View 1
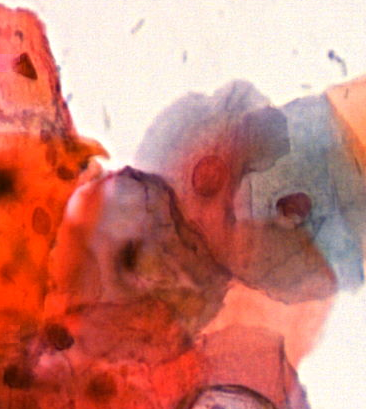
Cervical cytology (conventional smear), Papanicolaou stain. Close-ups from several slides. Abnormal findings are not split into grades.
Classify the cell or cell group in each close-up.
Classified as negative for intraepithelial lesion or malignancy (NILM).
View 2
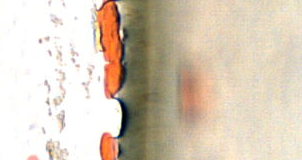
Interpretation: unsuitable for assessment.
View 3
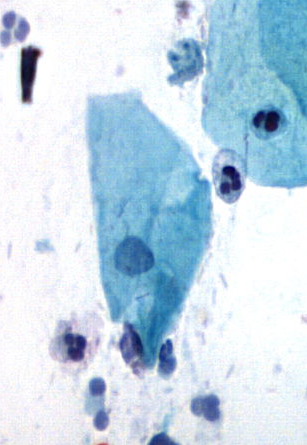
Interpretation: negative for intraepithelial lesion or malignancy (NILM).
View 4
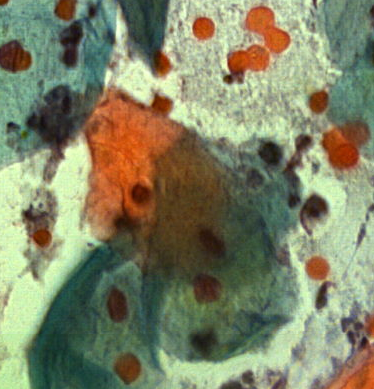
Read as negative for intraepithelial lesion or malignancy (NILM).
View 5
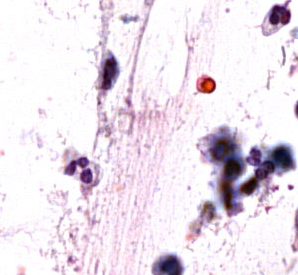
Interpretation: unsuitable for assessment.